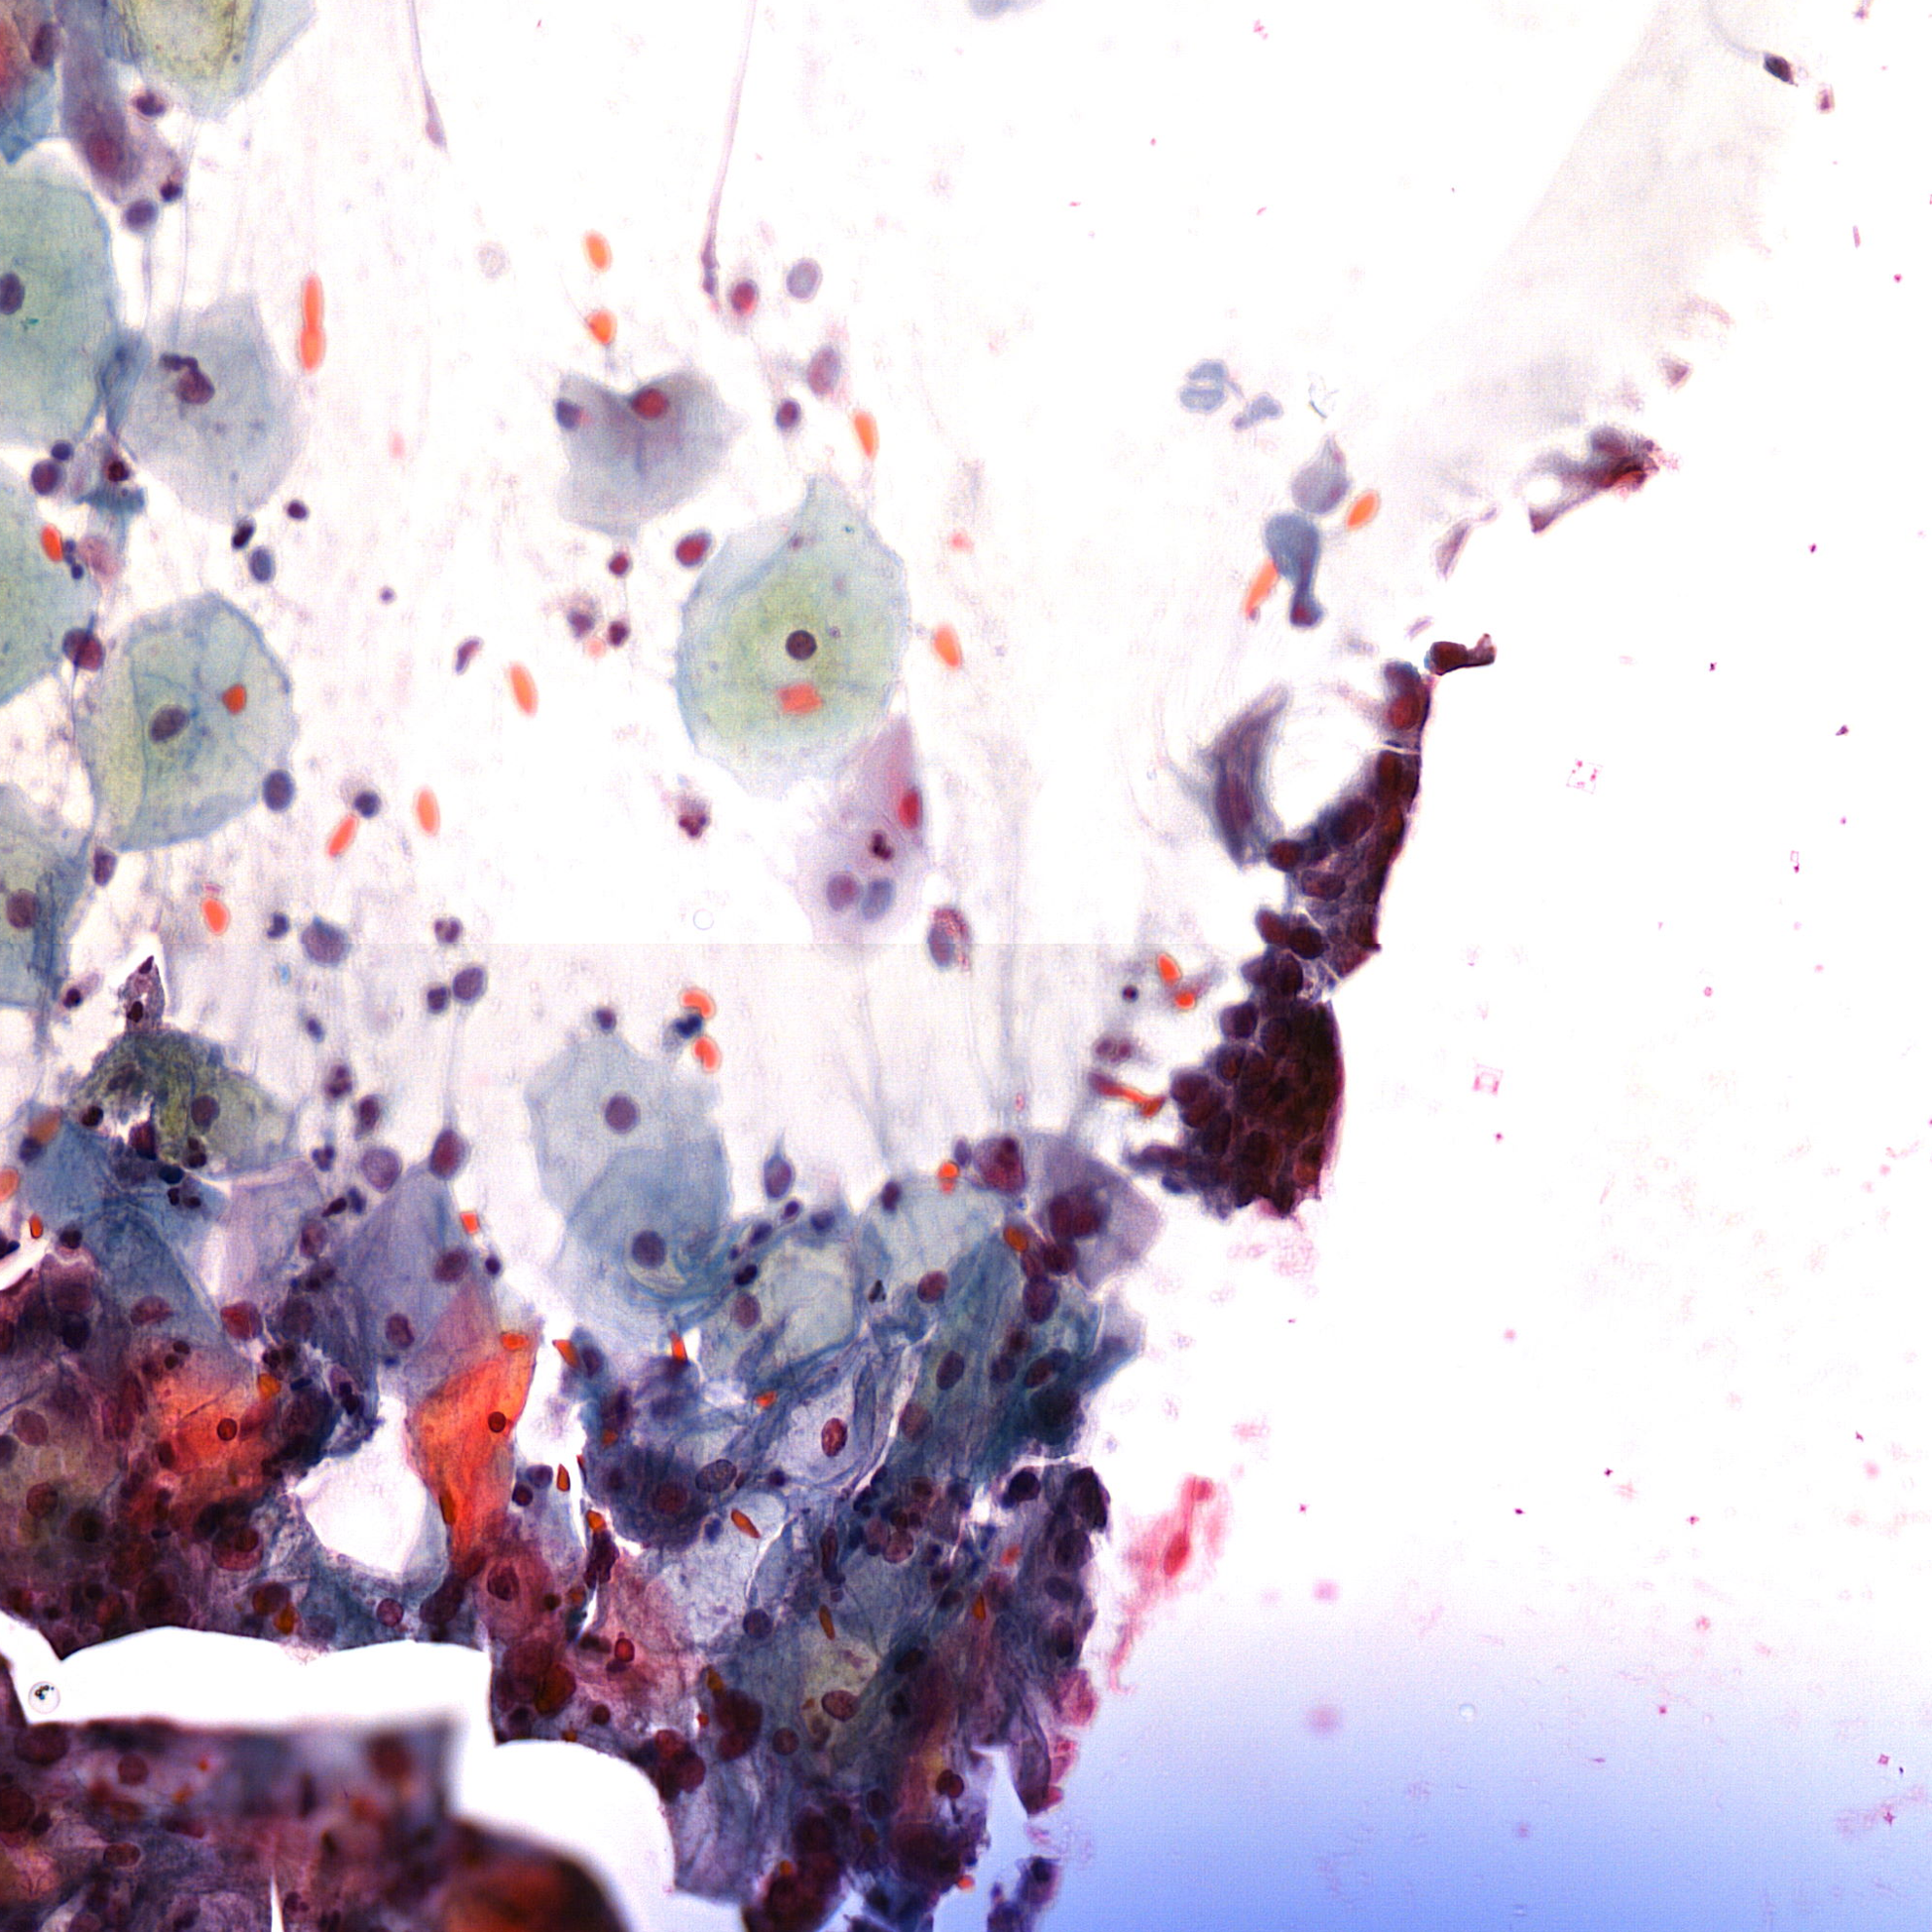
Papanicolaou-stained cervical smear.
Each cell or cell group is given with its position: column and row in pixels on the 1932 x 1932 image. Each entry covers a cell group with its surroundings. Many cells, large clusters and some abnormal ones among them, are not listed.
- column 94, row 1192: normal cells (NILM)
- column 657, row 1233: normal cells (NILM)
- column 439, row 1263: normal cells (NILM)
- column 978, row 1562: normal cells (NILM)
- column 726, row 1866: normal cells (NILM)